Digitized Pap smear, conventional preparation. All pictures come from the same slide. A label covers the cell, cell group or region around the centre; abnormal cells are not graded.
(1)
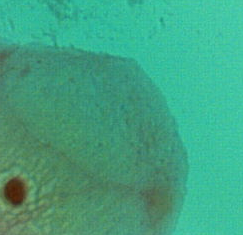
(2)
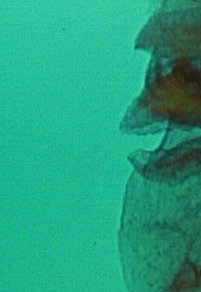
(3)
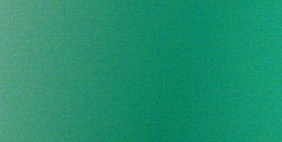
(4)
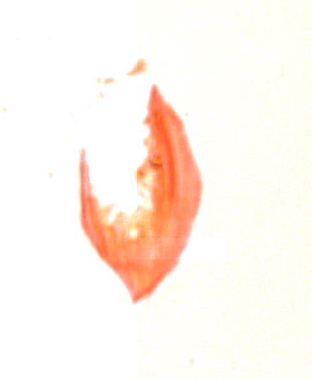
{"image_1": "not interpretable", "image_2": "not interpretable", "image_3": "not interpretable", "image_4": "not interpretable"}